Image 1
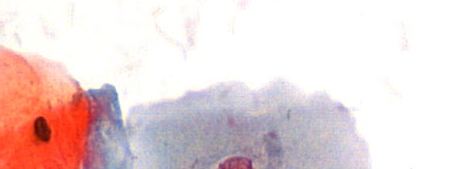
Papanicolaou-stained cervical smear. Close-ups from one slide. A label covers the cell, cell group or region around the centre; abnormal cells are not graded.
Read as unsuitable for assessment.
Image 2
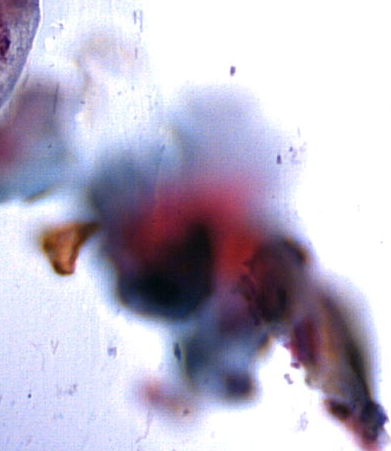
Unsuitable for assessment.
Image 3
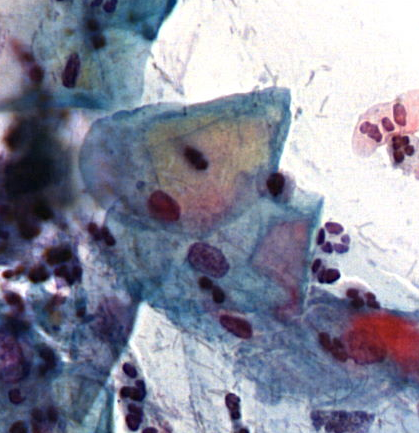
Negative for intraepithelial lesion or malignancy (NILM).
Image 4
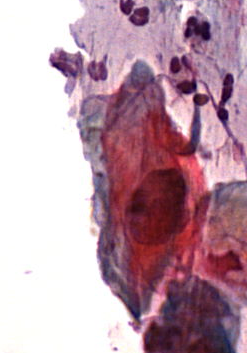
Seen here: epithelial cell abnormality.
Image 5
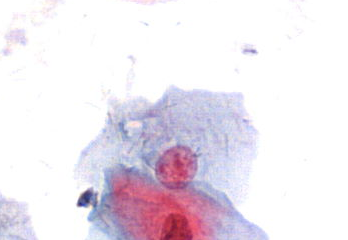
Interpretation: negative for intraepithelial lesion or malignancy (NILM).
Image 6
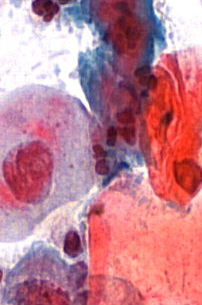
Read as epithelial cell abnormality.